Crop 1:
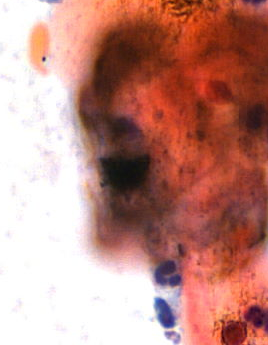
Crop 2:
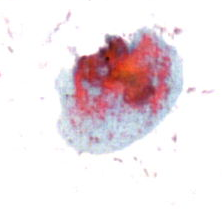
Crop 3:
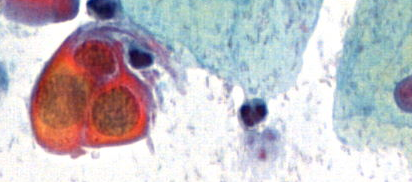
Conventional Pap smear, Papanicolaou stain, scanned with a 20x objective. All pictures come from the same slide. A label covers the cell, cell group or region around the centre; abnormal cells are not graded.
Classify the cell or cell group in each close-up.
Crop 1: unsuitable for assessment
Crop 2: unsuitable for assessment
Crop 3: abnormal cells (epithelial cell abnormality)